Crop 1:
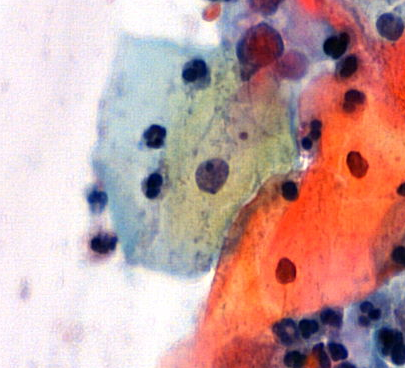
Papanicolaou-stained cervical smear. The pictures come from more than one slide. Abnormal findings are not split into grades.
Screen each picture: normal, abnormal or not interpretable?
No epithelial abnormality (NILM).
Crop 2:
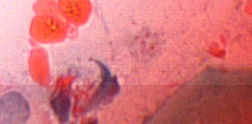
Seen here: unsuitable for assessment.
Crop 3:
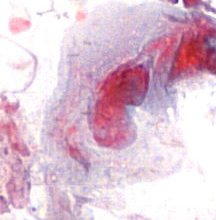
Interpretation: epithelial cell abnormality.
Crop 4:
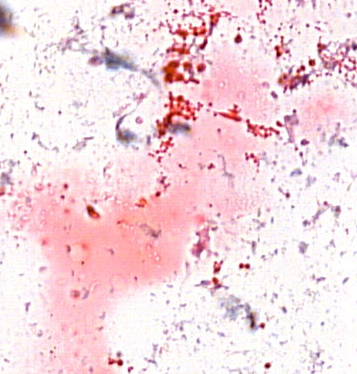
Classified as unsuitable for assessment.